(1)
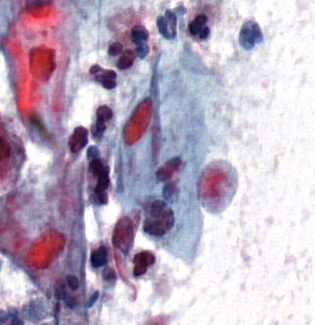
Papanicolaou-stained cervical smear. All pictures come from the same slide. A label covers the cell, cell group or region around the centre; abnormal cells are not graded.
{"screening_result": "abnormal cells (epithelial cell abnormality)"}
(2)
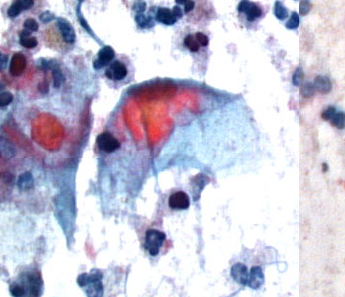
{"screening_result": "not interpretable"}
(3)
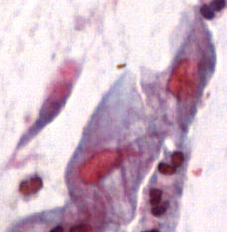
{"screening_result": "not interpretable"}